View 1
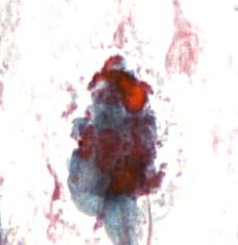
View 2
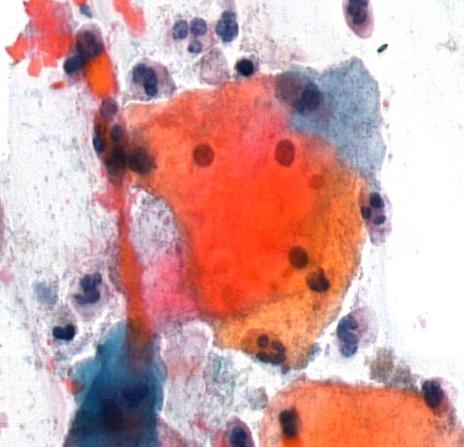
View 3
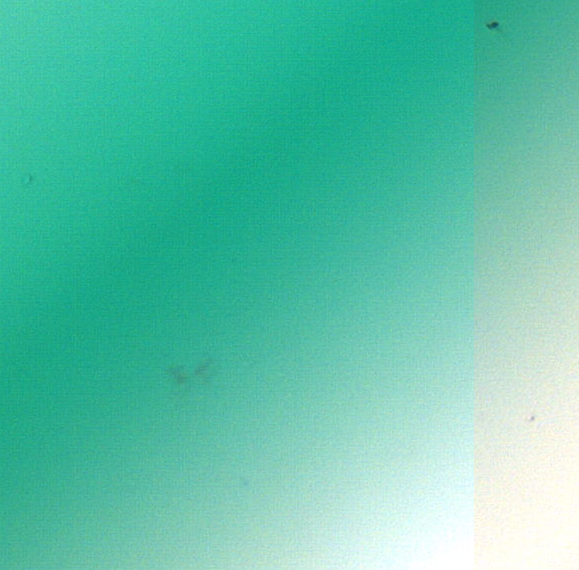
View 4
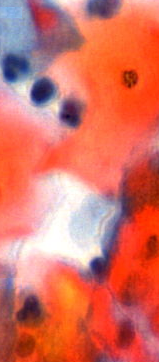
Cervical cytology (conventional smear), Papanicolaou stain.
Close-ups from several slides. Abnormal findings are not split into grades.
View 1: unsuitable for assessment
View 2: negative for intraepithelial lesion or malignancy (NILM)
View 3: unsuitable for assessment
View 4: negative for intraepithelial lesion or malignancy (NILM)